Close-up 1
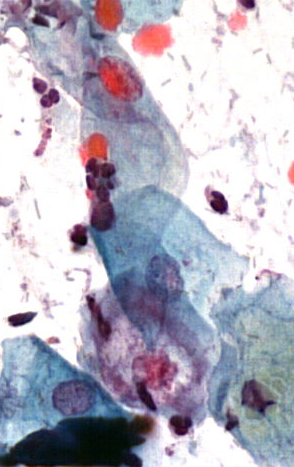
Papanicolaou-stained cervical smear.
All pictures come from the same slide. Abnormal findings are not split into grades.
Read as abnormal cells (epithelial cell abnormality).
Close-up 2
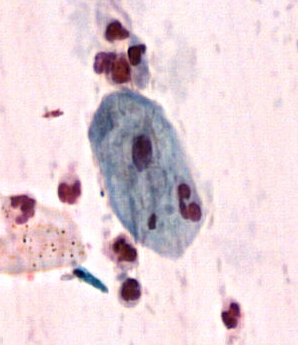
Classified as negative for intraepithelial lesion or malignancy (NILM).
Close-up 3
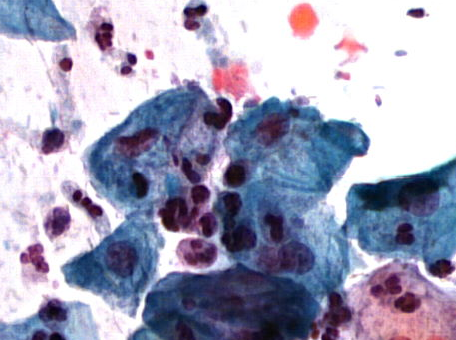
Seen here: negative for intraepithelial lesion or malignancy (NILM).
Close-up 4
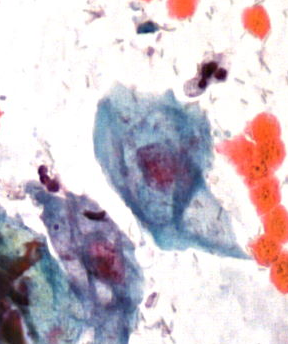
Seen here: abnormal cells (epithelial cell abnormality).
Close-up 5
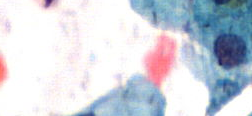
Classified as not interpretable.
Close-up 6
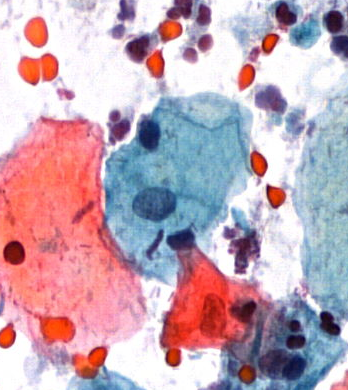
Classified as abnormal cells (epithelial cell abnormality).